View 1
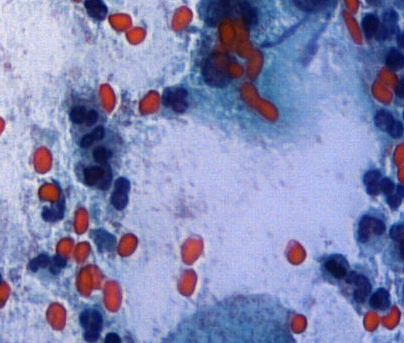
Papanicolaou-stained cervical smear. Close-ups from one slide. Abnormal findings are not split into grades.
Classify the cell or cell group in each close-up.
Read as not interpretable.
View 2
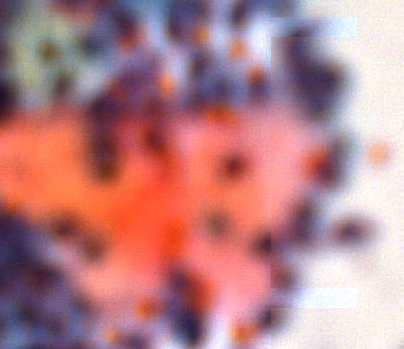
Read as not interpretable.
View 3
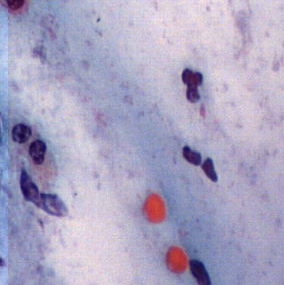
Classified as not interpretable.
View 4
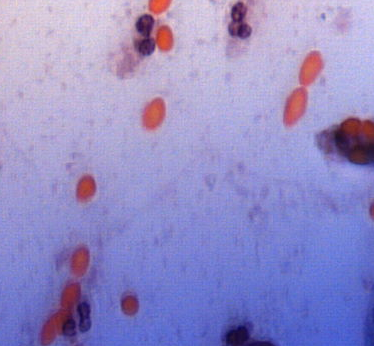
Not interpretable.
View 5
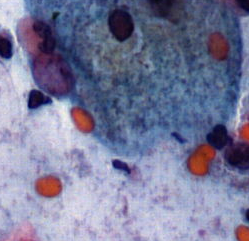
Seen here: normal cells (NILM).
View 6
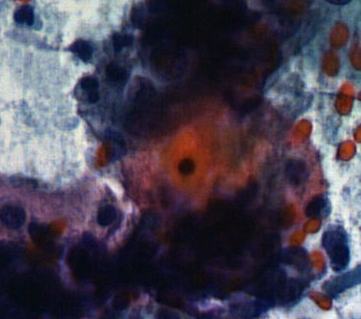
Read as not interpretable.
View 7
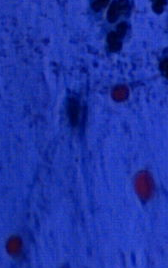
Read as not interpretable.
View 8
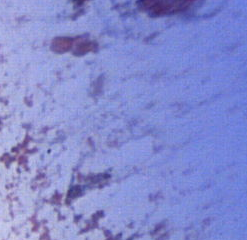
Not interpretable.